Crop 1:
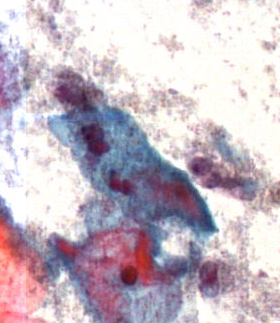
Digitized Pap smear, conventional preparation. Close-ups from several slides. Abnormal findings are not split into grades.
Screening result: normal, NILM
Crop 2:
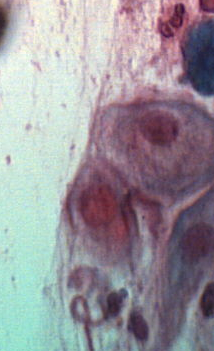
Screening result: abnormal epithelial cells
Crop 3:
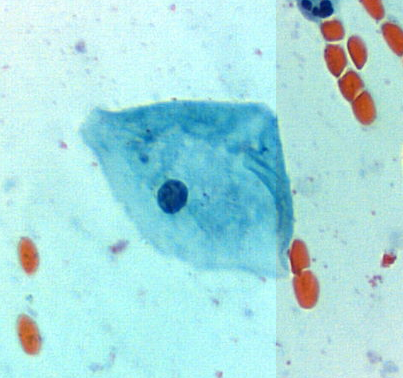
Screening result: normal, NILM
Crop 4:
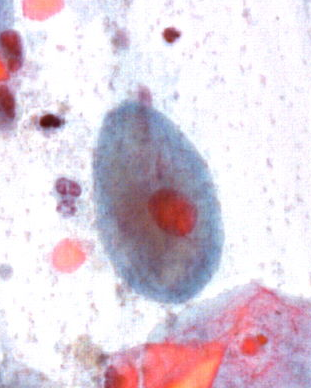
Screening result: normal, NILM
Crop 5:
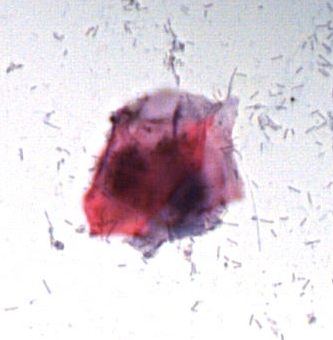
Screening result: not suitable for evaluation
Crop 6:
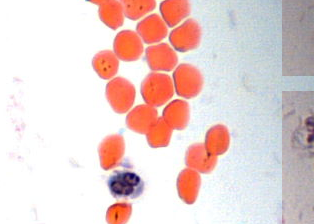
Screening result: not suitable for evaluation
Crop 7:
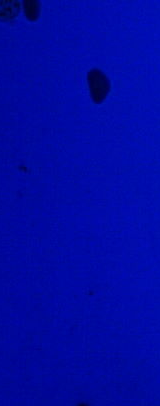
Screening result: not suitable for evaluation
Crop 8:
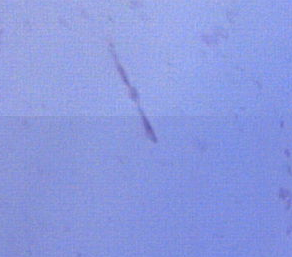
Screening result: not suitable for evaluation